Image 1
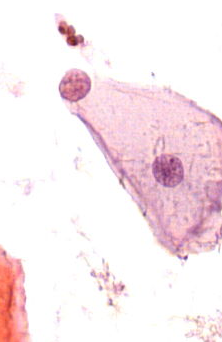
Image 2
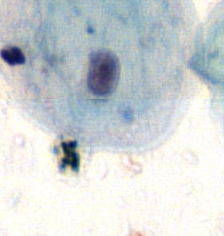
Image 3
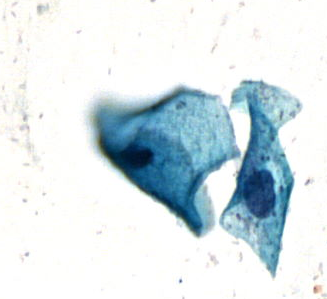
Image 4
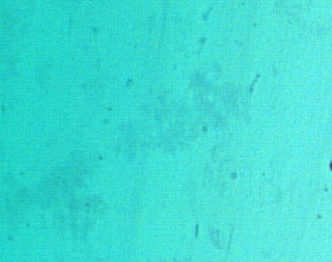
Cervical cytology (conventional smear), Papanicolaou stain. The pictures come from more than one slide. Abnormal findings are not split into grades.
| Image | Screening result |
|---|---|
| 1 | normal, NILM |
| 2 | normal, NILM |
| 3 | abnormal cells (epithelial cell abnormality) |
| 4 | unsuitable for assessment |